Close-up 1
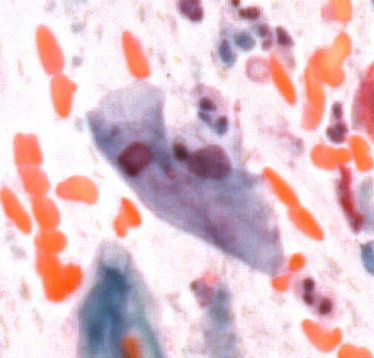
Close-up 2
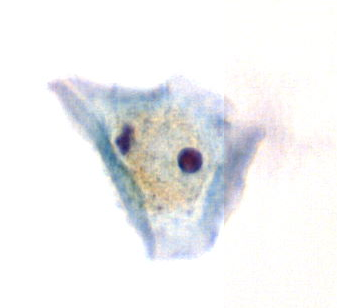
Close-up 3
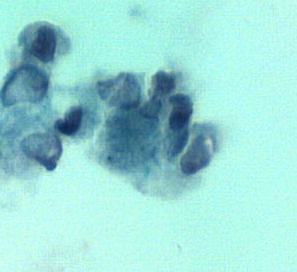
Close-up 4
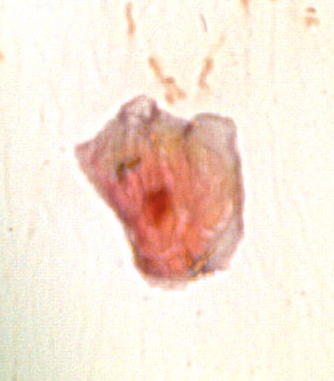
Conventional Pap smear, Papanicolaou stain, scanned with a 20x objective.
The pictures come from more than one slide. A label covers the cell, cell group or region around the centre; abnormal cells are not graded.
Close-up 1: not interpretable
Close-up 2: normal, NILM
Close-up 3: normal, NILM
Close-up 4: not interpretable